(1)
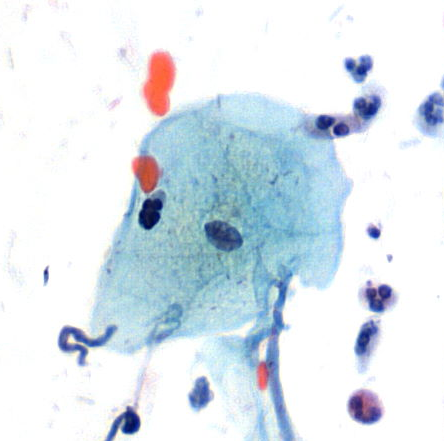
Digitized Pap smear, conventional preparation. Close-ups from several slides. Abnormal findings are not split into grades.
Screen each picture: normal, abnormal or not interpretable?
Normal cells (NILM).
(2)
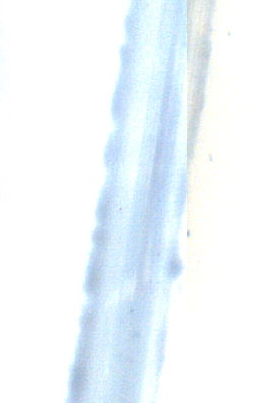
Interpretation: unsuitable for assessment.